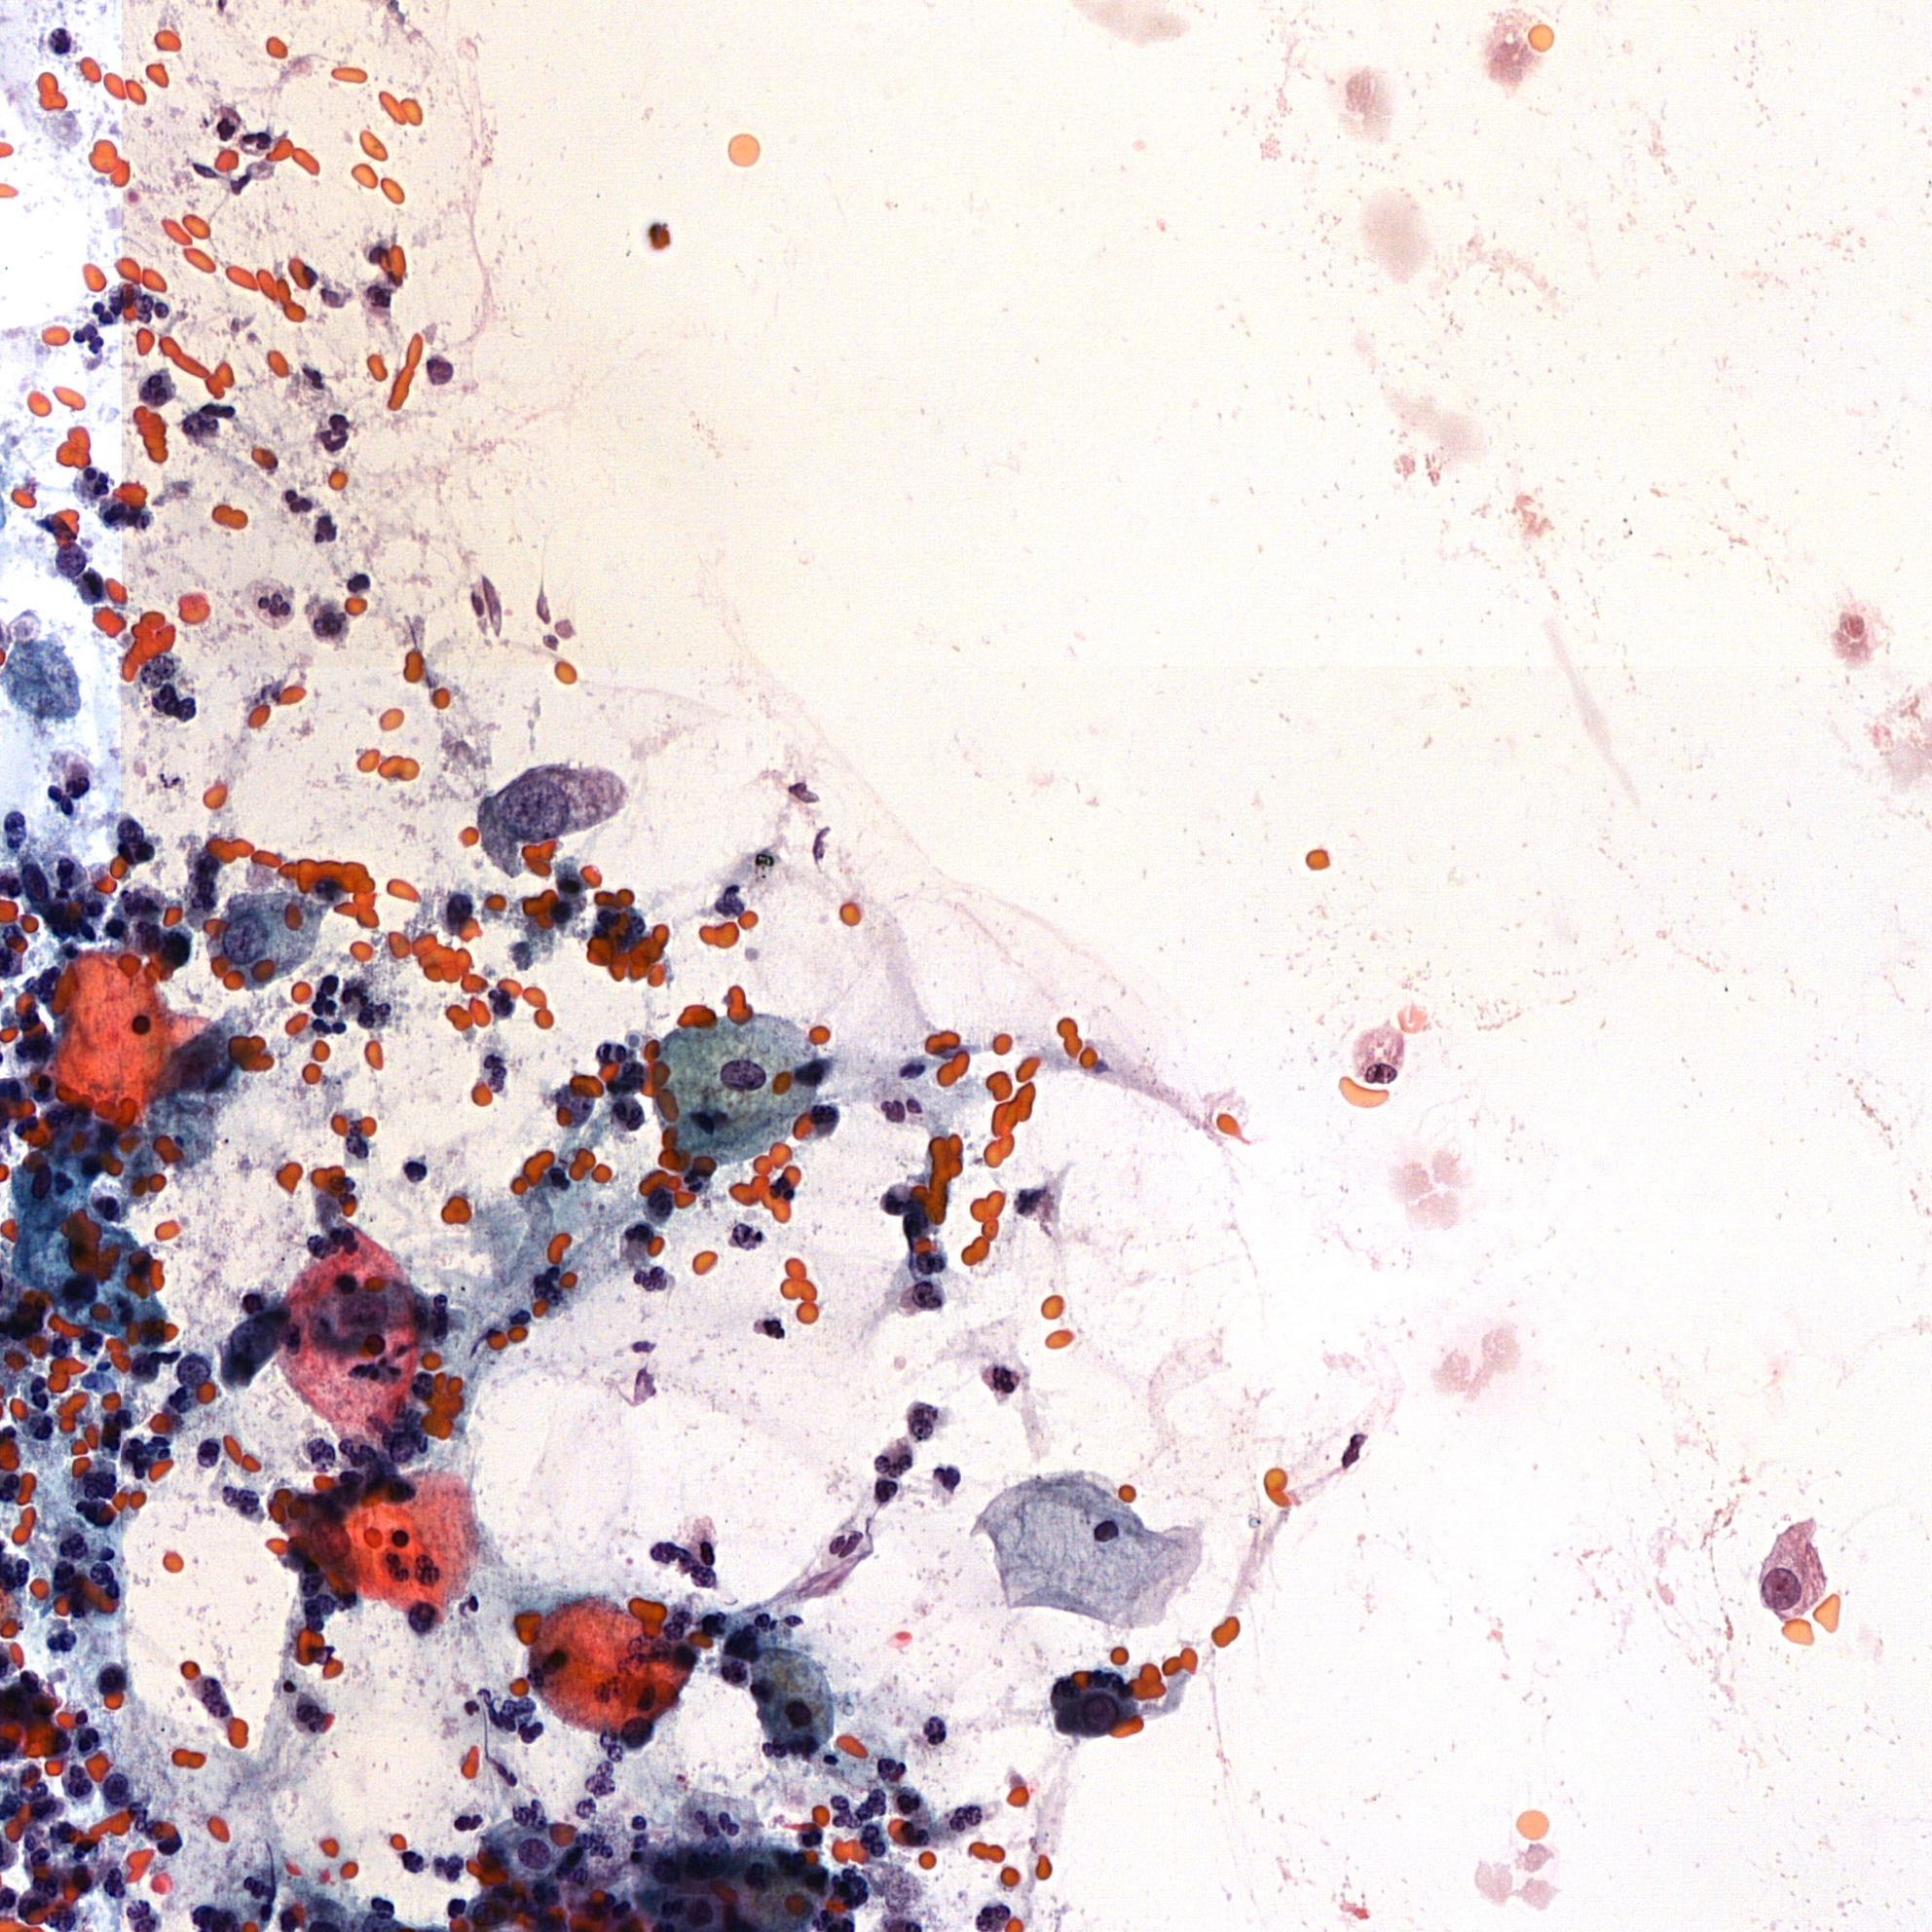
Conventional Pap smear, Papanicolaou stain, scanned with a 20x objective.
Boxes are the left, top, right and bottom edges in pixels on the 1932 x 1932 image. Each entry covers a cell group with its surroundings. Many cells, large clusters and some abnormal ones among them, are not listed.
Not interpretable at left=26, top=118, right=307, bottom=354
Not interpretable at left=0, top=556, right=153, bottom=782
Normal cells (NILM) at left=581, top=933, right=895, bottom=1254
Not interpretable at left=0, top=1161, right=141, bottom=1404
Normal cells (NILM) at left=442, top=1519, right=771, bottom=1829
Normal cells (NILM) at left=642, top=1532, right=939, bottom=1846